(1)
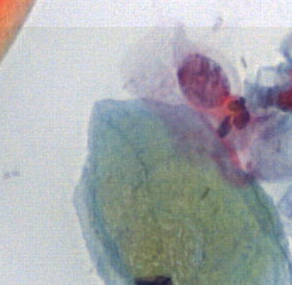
Papanicolaou-stained cervical smear.
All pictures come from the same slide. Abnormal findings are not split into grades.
Seen here: unsuitable for assessment.
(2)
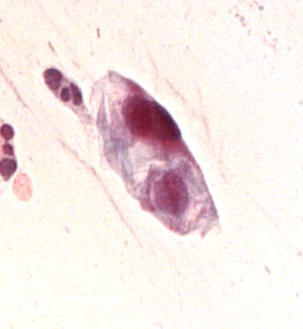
Interpretation: abnormal cells (epithelial cell abnormality).
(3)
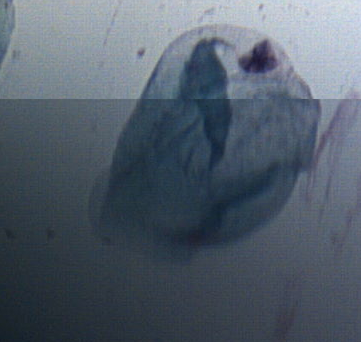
Classified as unsuitable for assessment.